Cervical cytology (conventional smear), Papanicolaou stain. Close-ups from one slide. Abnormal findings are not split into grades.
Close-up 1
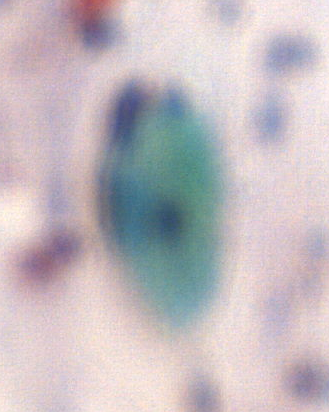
{"screening_result": "not interpretable"}
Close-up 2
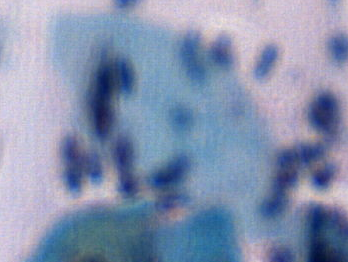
{"screening_result": "not interpretable"}
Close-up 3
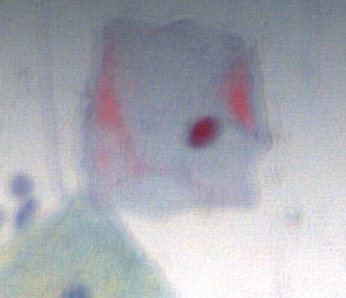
{"screening_result": "not interpretable"}
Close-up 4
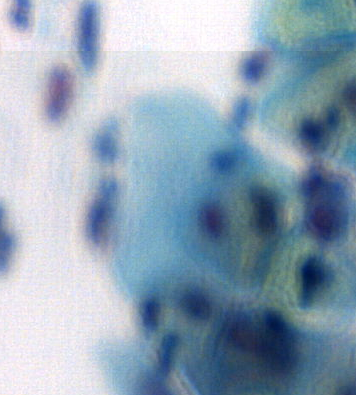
{"screening_result": "not interpretable"}